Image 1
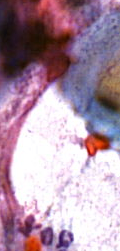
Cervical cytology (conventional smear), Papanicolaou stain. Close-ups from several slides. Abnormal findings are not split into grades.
Unsuitable for assessment.
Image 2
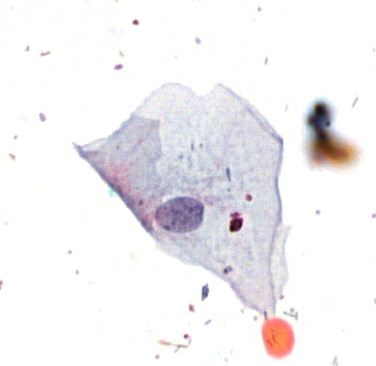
Interpretation: negative for intraepithelial lesion or malignancy (NILM).
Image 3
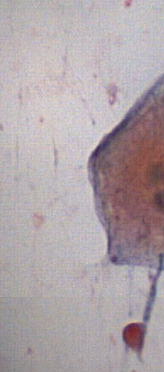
Classified as unsuitable for assessment.
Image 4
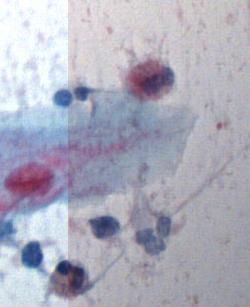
Read as unsuitable for assessment.
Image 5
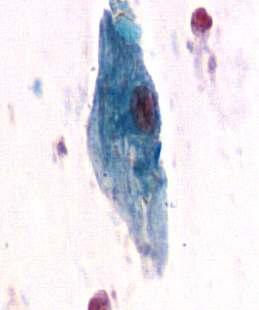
Classified as negative for intraepithelial lesion or malignancy (NILM).
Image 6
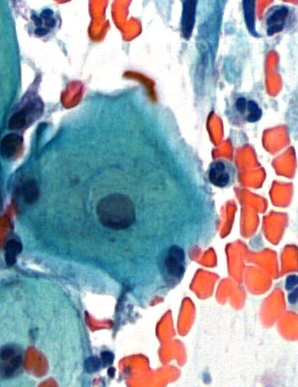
Read as negative for intraepithelial lesion or malignancy (NILM).